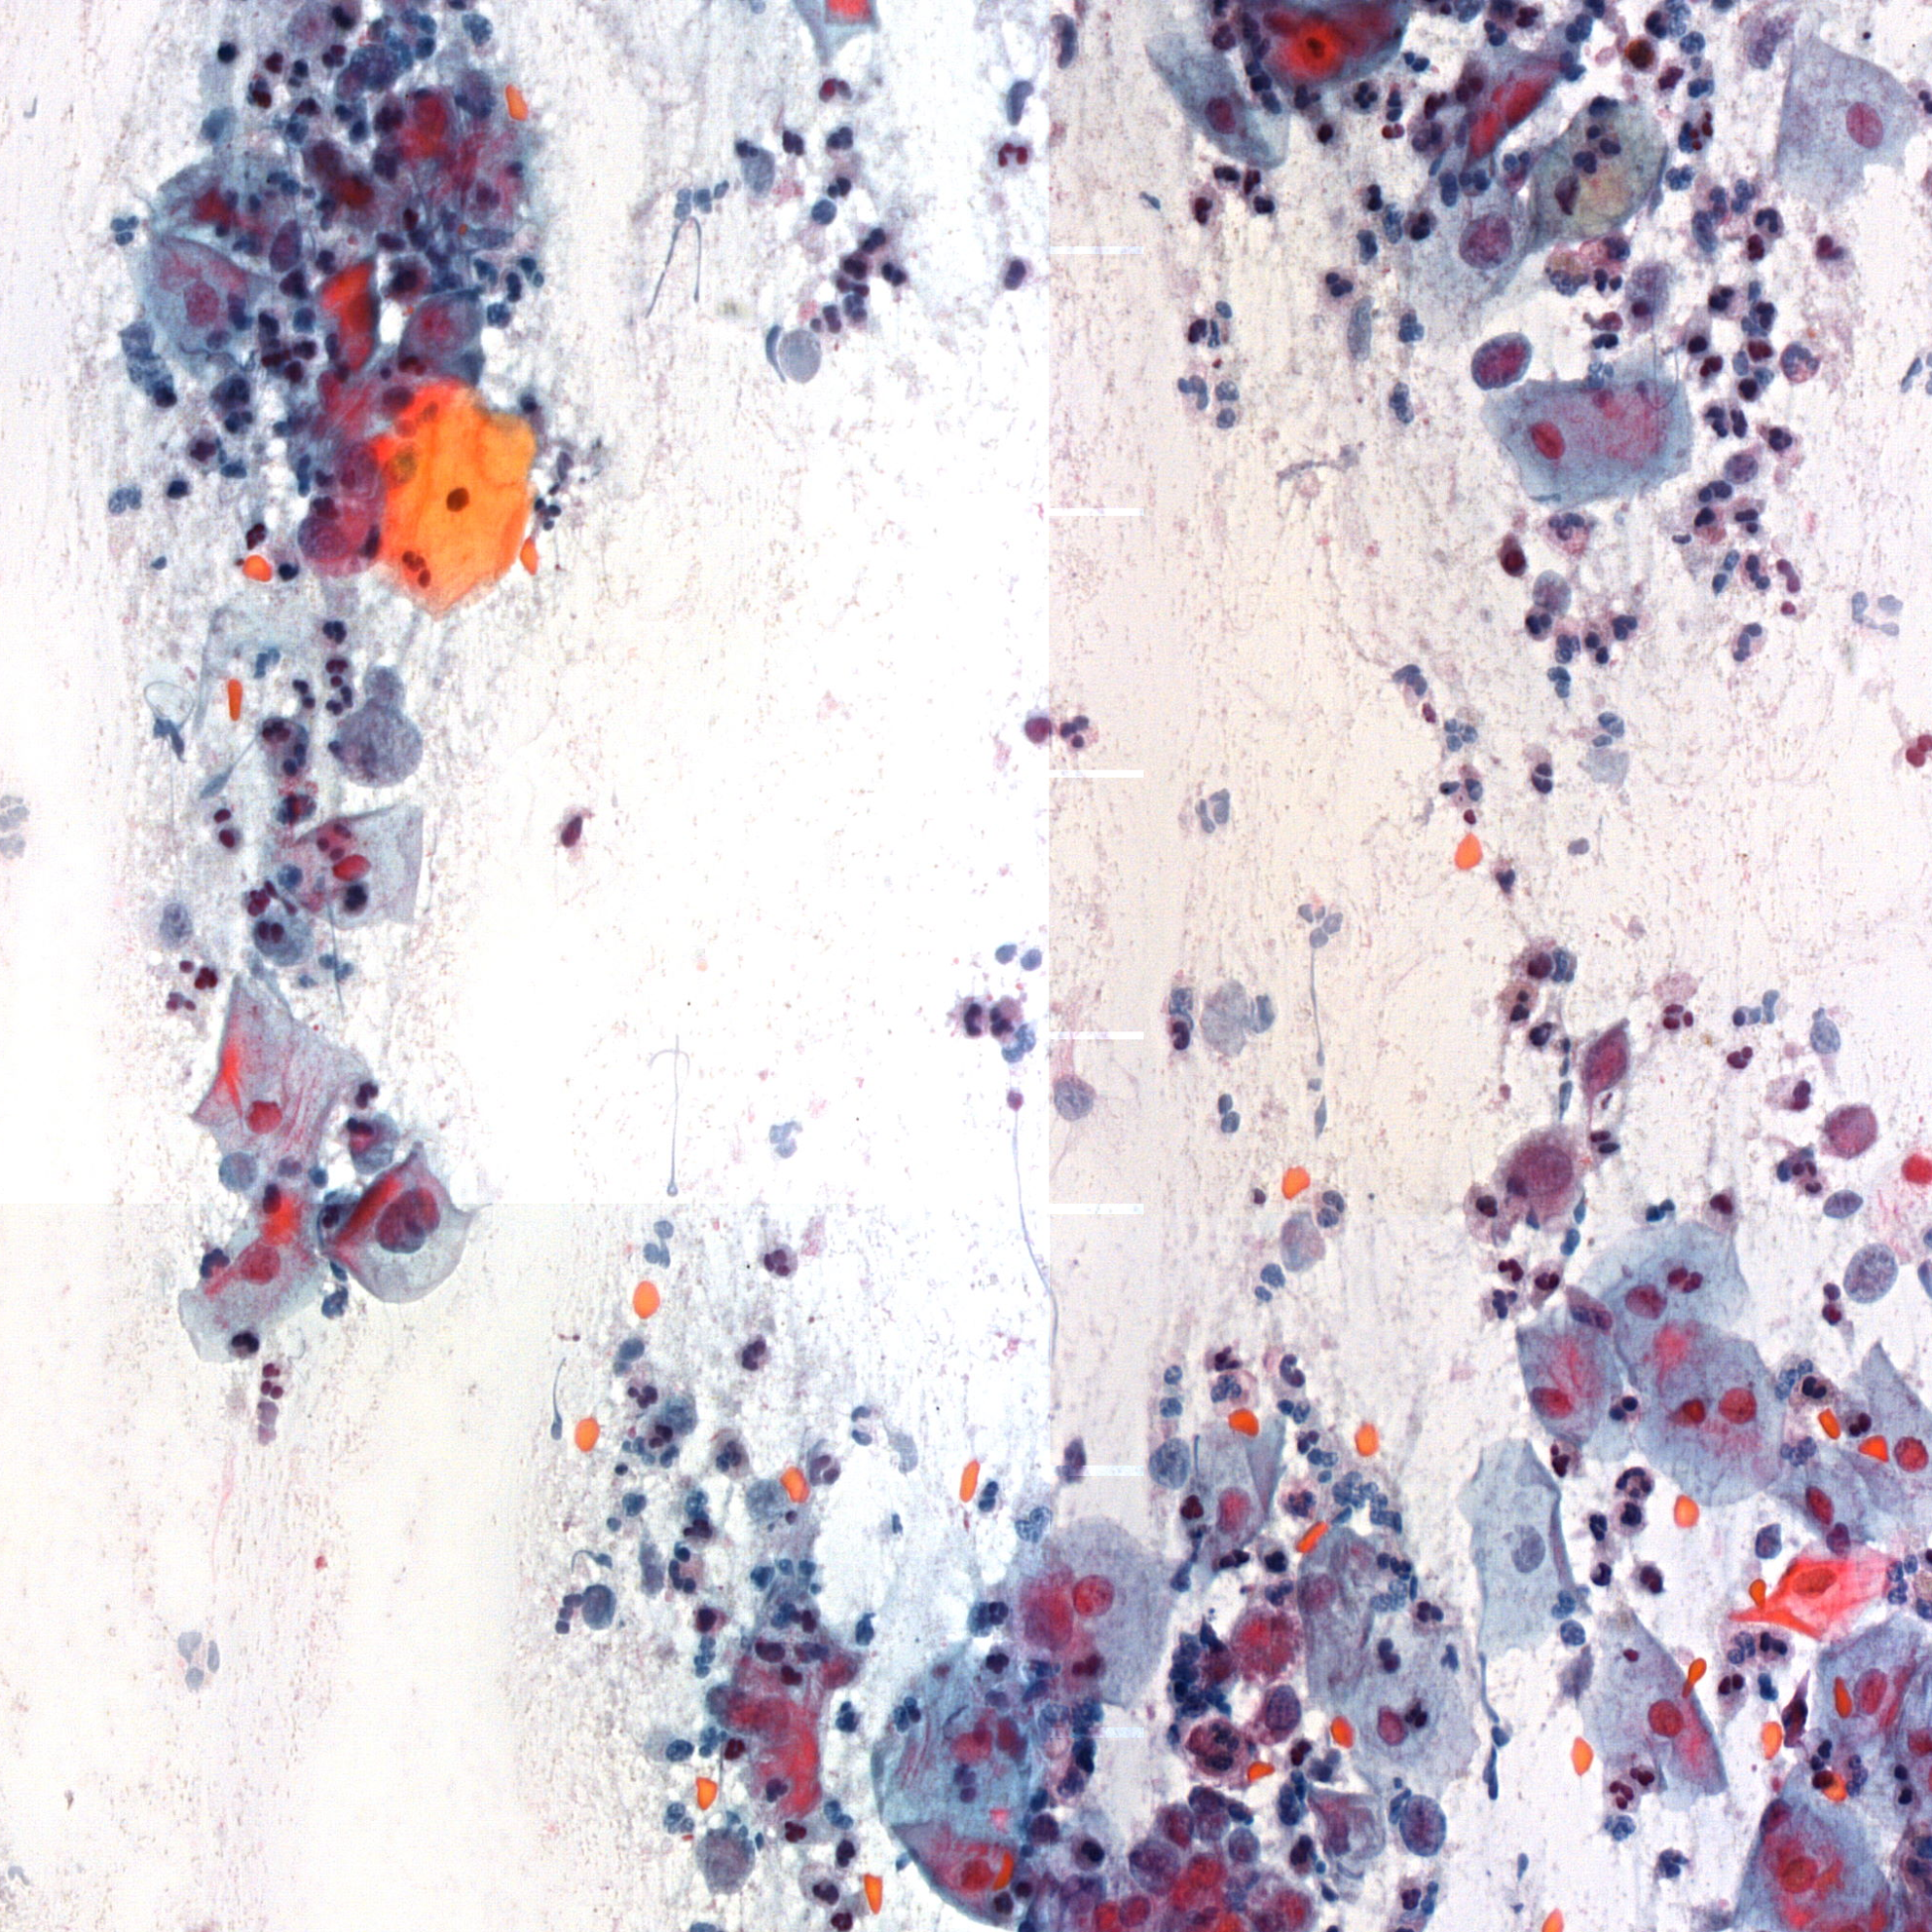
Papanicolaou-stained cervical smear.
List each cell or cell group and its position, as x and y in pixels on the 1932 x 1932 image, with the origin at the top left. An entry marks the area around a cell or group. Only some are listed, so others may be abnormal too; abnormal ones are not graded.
1. Abnormal epithelial cells: x=1234, y=79
2. Normal, NILM: x=1847, y=100
3. Abnormal epithelial cells: x=1646, y=167
4. Normal, NILM: x=1927, y=174
5. Normal, NILM: x=1593, y=438
6. Normal, NILM: x=318, y=1073
7. Abnormal epithelial cells: x=1222, y=1536